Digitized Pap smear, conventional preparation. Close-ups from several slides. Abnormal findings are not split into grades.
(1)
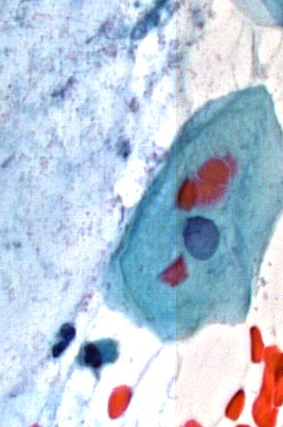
Read as normal cells (NILM).
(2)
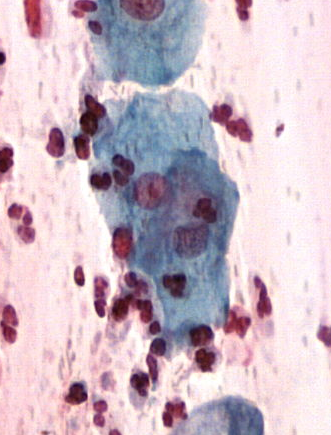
Interpretation: normal cells (NILM).
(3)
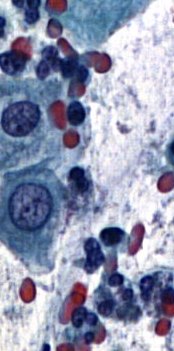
Interpretation: abnormal cells (epithelial cell abnormality).
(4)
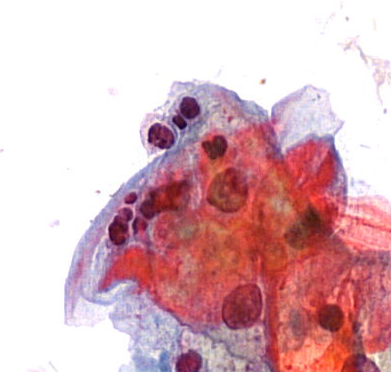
Seen here: normal cells (NILM).
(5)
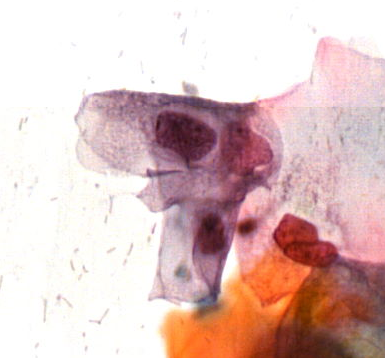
Abnormal cells (epithelial cell abnormality).